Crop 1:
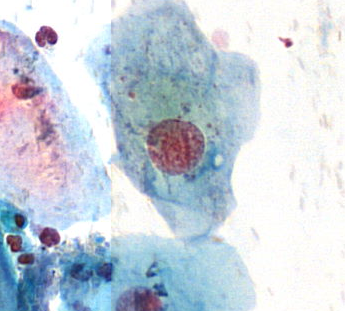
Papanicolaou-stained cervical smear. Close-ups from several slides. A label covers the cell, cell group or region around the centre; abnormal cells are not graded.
{"screening_result": "abnormal cells (epithelial cell abnormality)"}
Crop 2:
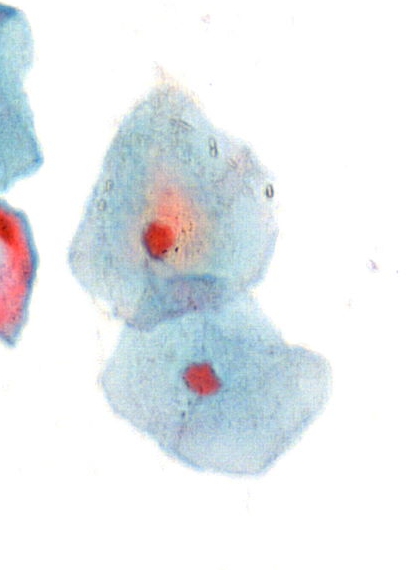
{"screening_result": "normal cells (NILM)"}
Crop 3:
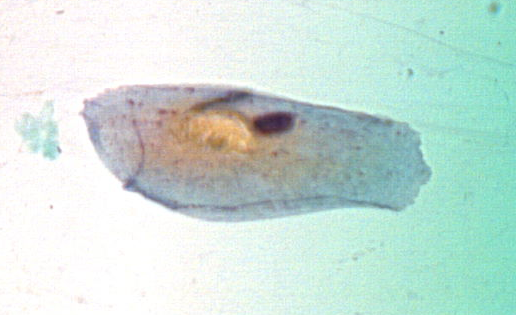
{"screening_result": "normal cells (NILM)"}
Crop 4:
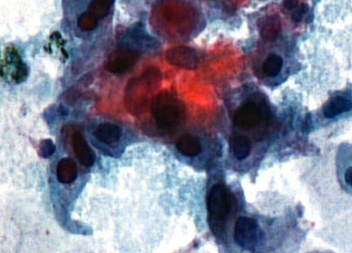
{"screening_result": "abnormal cells (epithelial cell abnormality)"}
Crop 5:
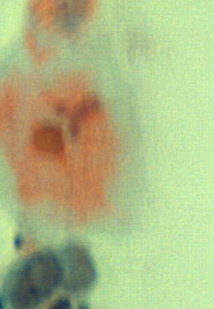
{"screening_result": "not interpretable"}